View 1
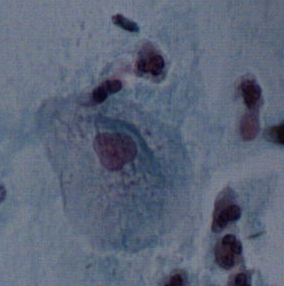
Papanicolaou-stained cervical smear.
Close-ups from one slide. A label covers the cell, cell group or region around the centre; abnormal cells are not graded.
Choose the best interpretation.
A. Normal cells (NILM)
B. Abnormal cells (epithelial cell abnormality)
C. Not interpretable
A. Normal cells (NILM)
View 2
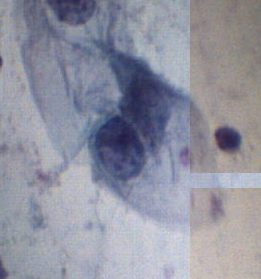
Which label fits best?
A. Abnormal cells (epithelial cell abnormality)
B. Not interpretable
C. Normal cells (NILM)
A. Abnormal cells (epithelial cell abnormality)